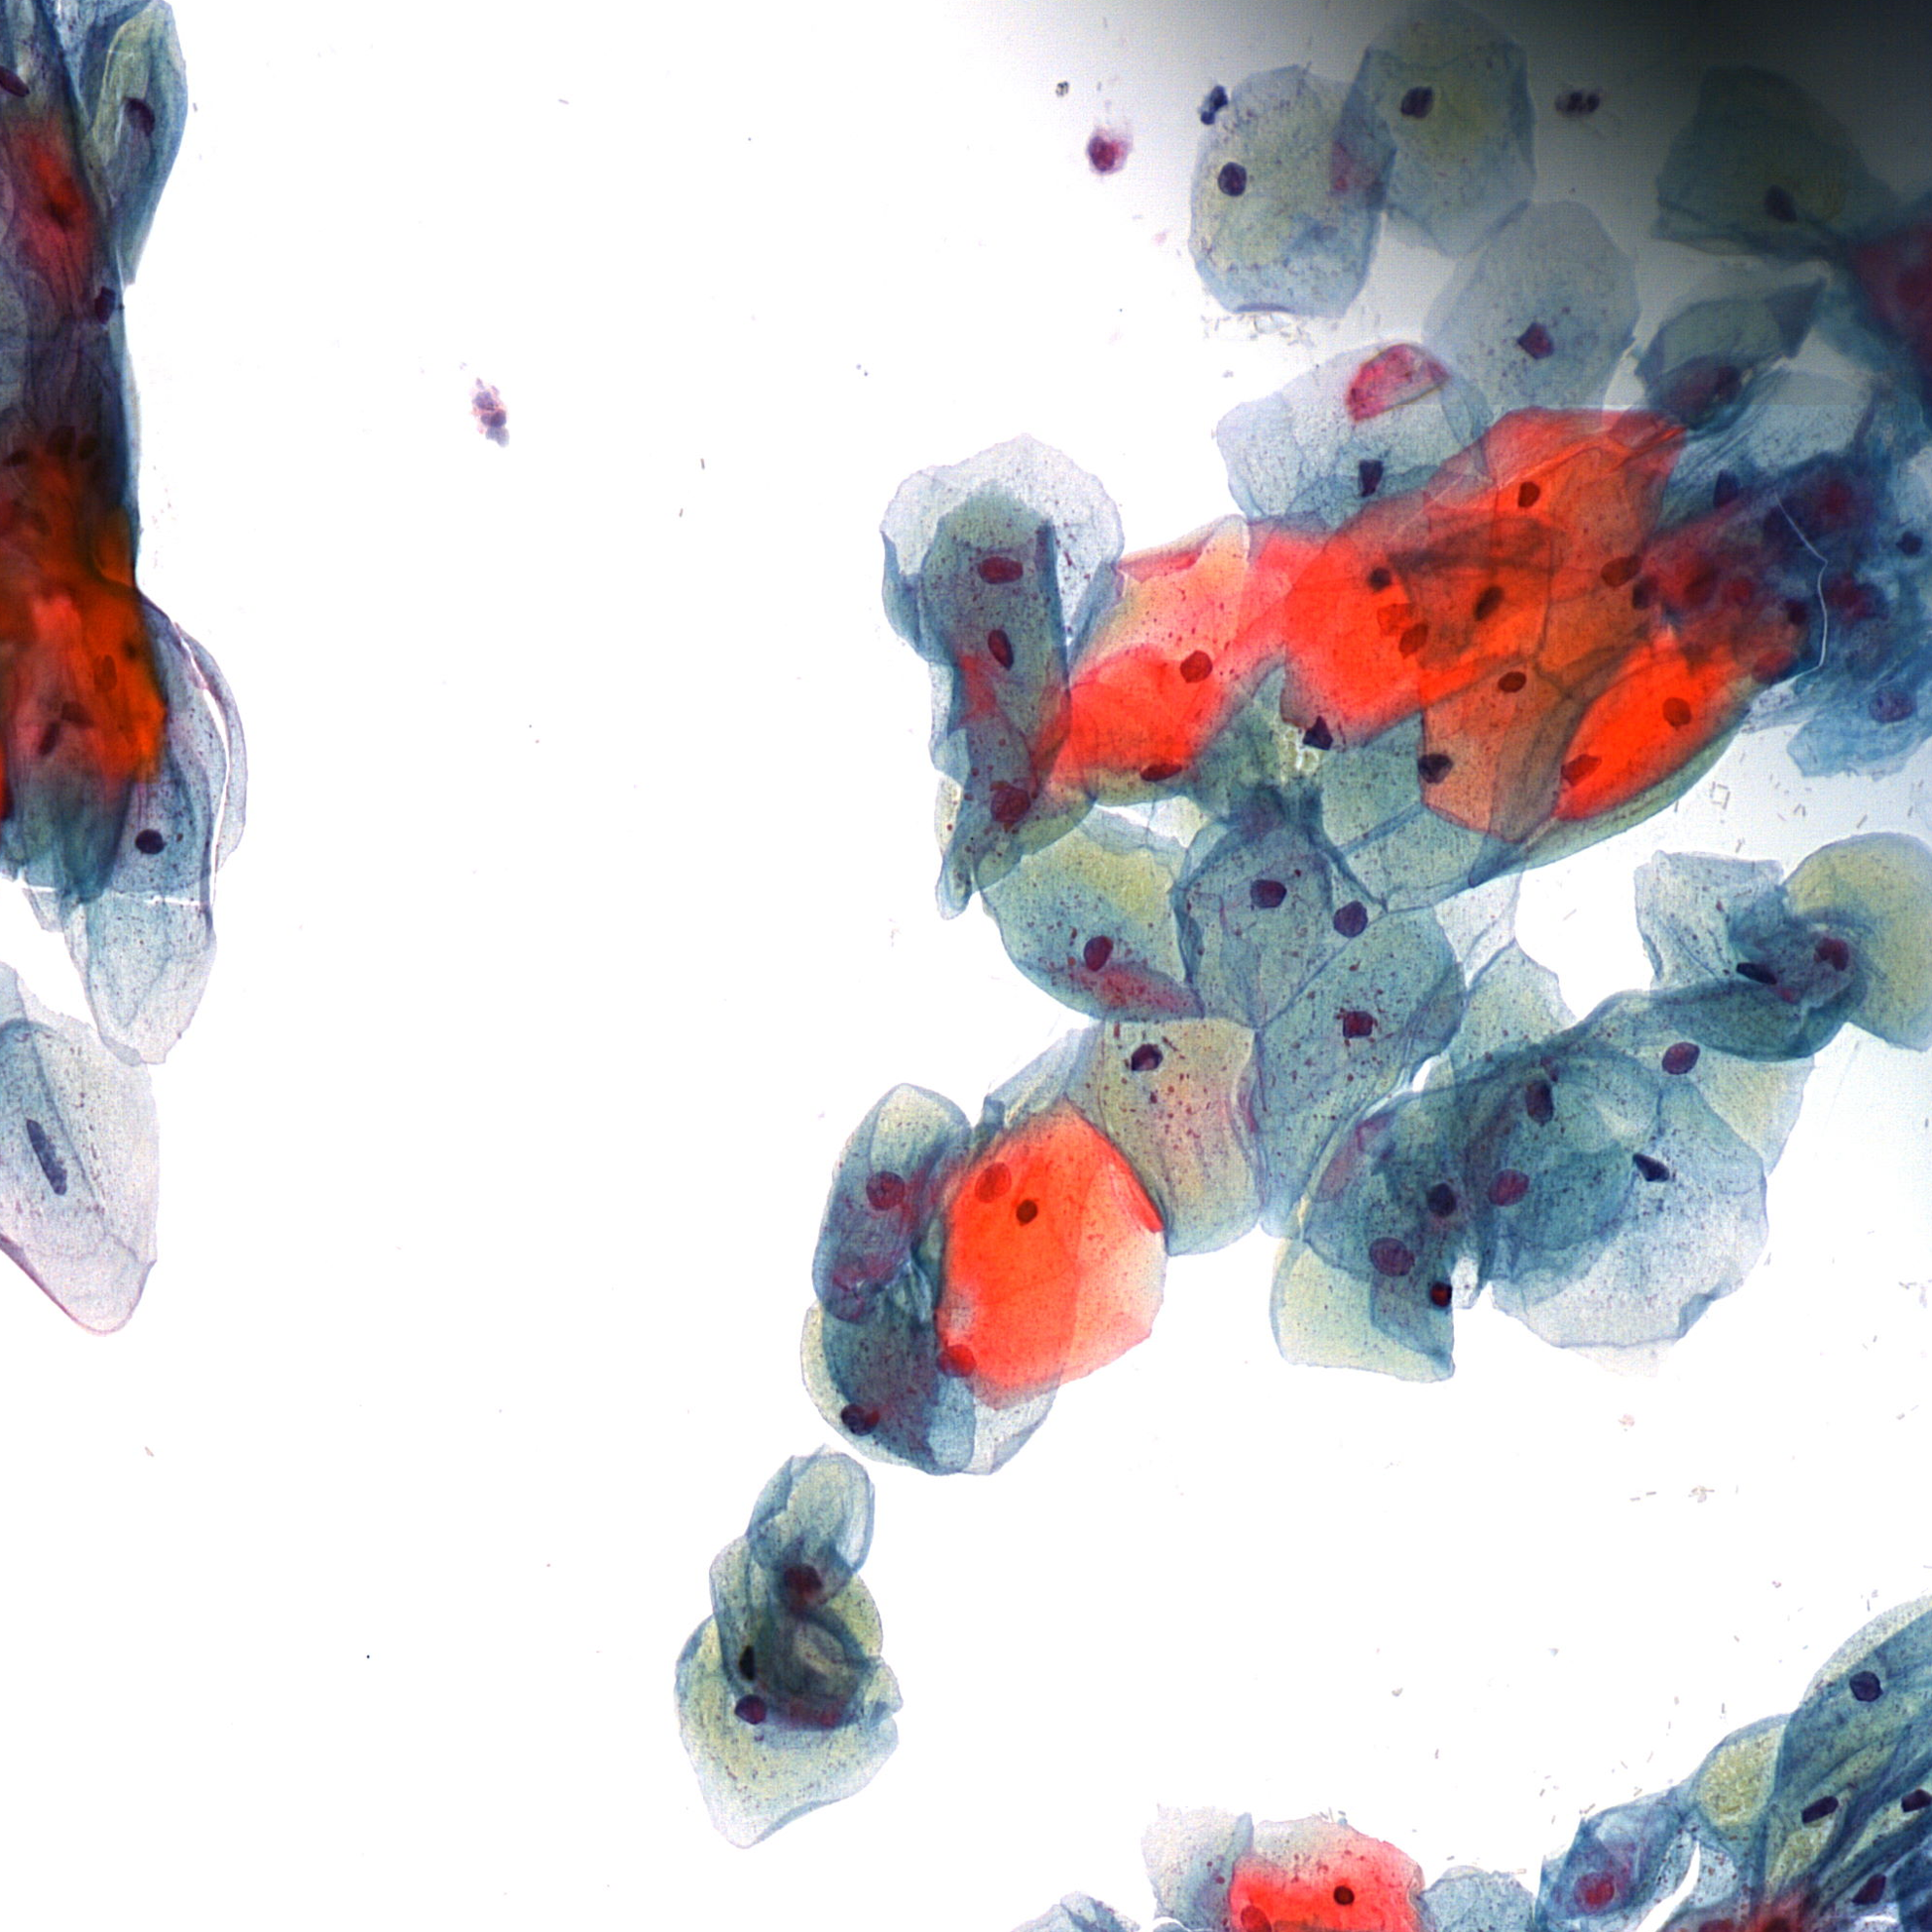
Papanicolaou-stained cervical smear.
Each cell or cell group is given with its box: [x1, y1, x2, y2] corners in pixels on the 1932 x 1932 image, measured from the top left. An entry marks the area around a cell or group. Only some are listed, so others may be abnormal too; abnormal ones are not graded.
Epithelial cell abnormality: [1723, 548, 1932, 859]
Not interpretable: [1561, 229, 1867, 521]; [0, 339, 274, 884]; [1172, 1759, 1516, 1932]; [1114, 1796, 1344, 1932]